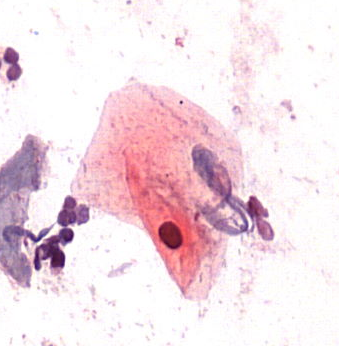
Digitized Pap smear, conventional preparation.
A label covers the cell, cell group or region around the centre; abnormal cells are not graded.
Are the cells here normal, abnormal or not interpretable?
Seen here: normal, NILM.